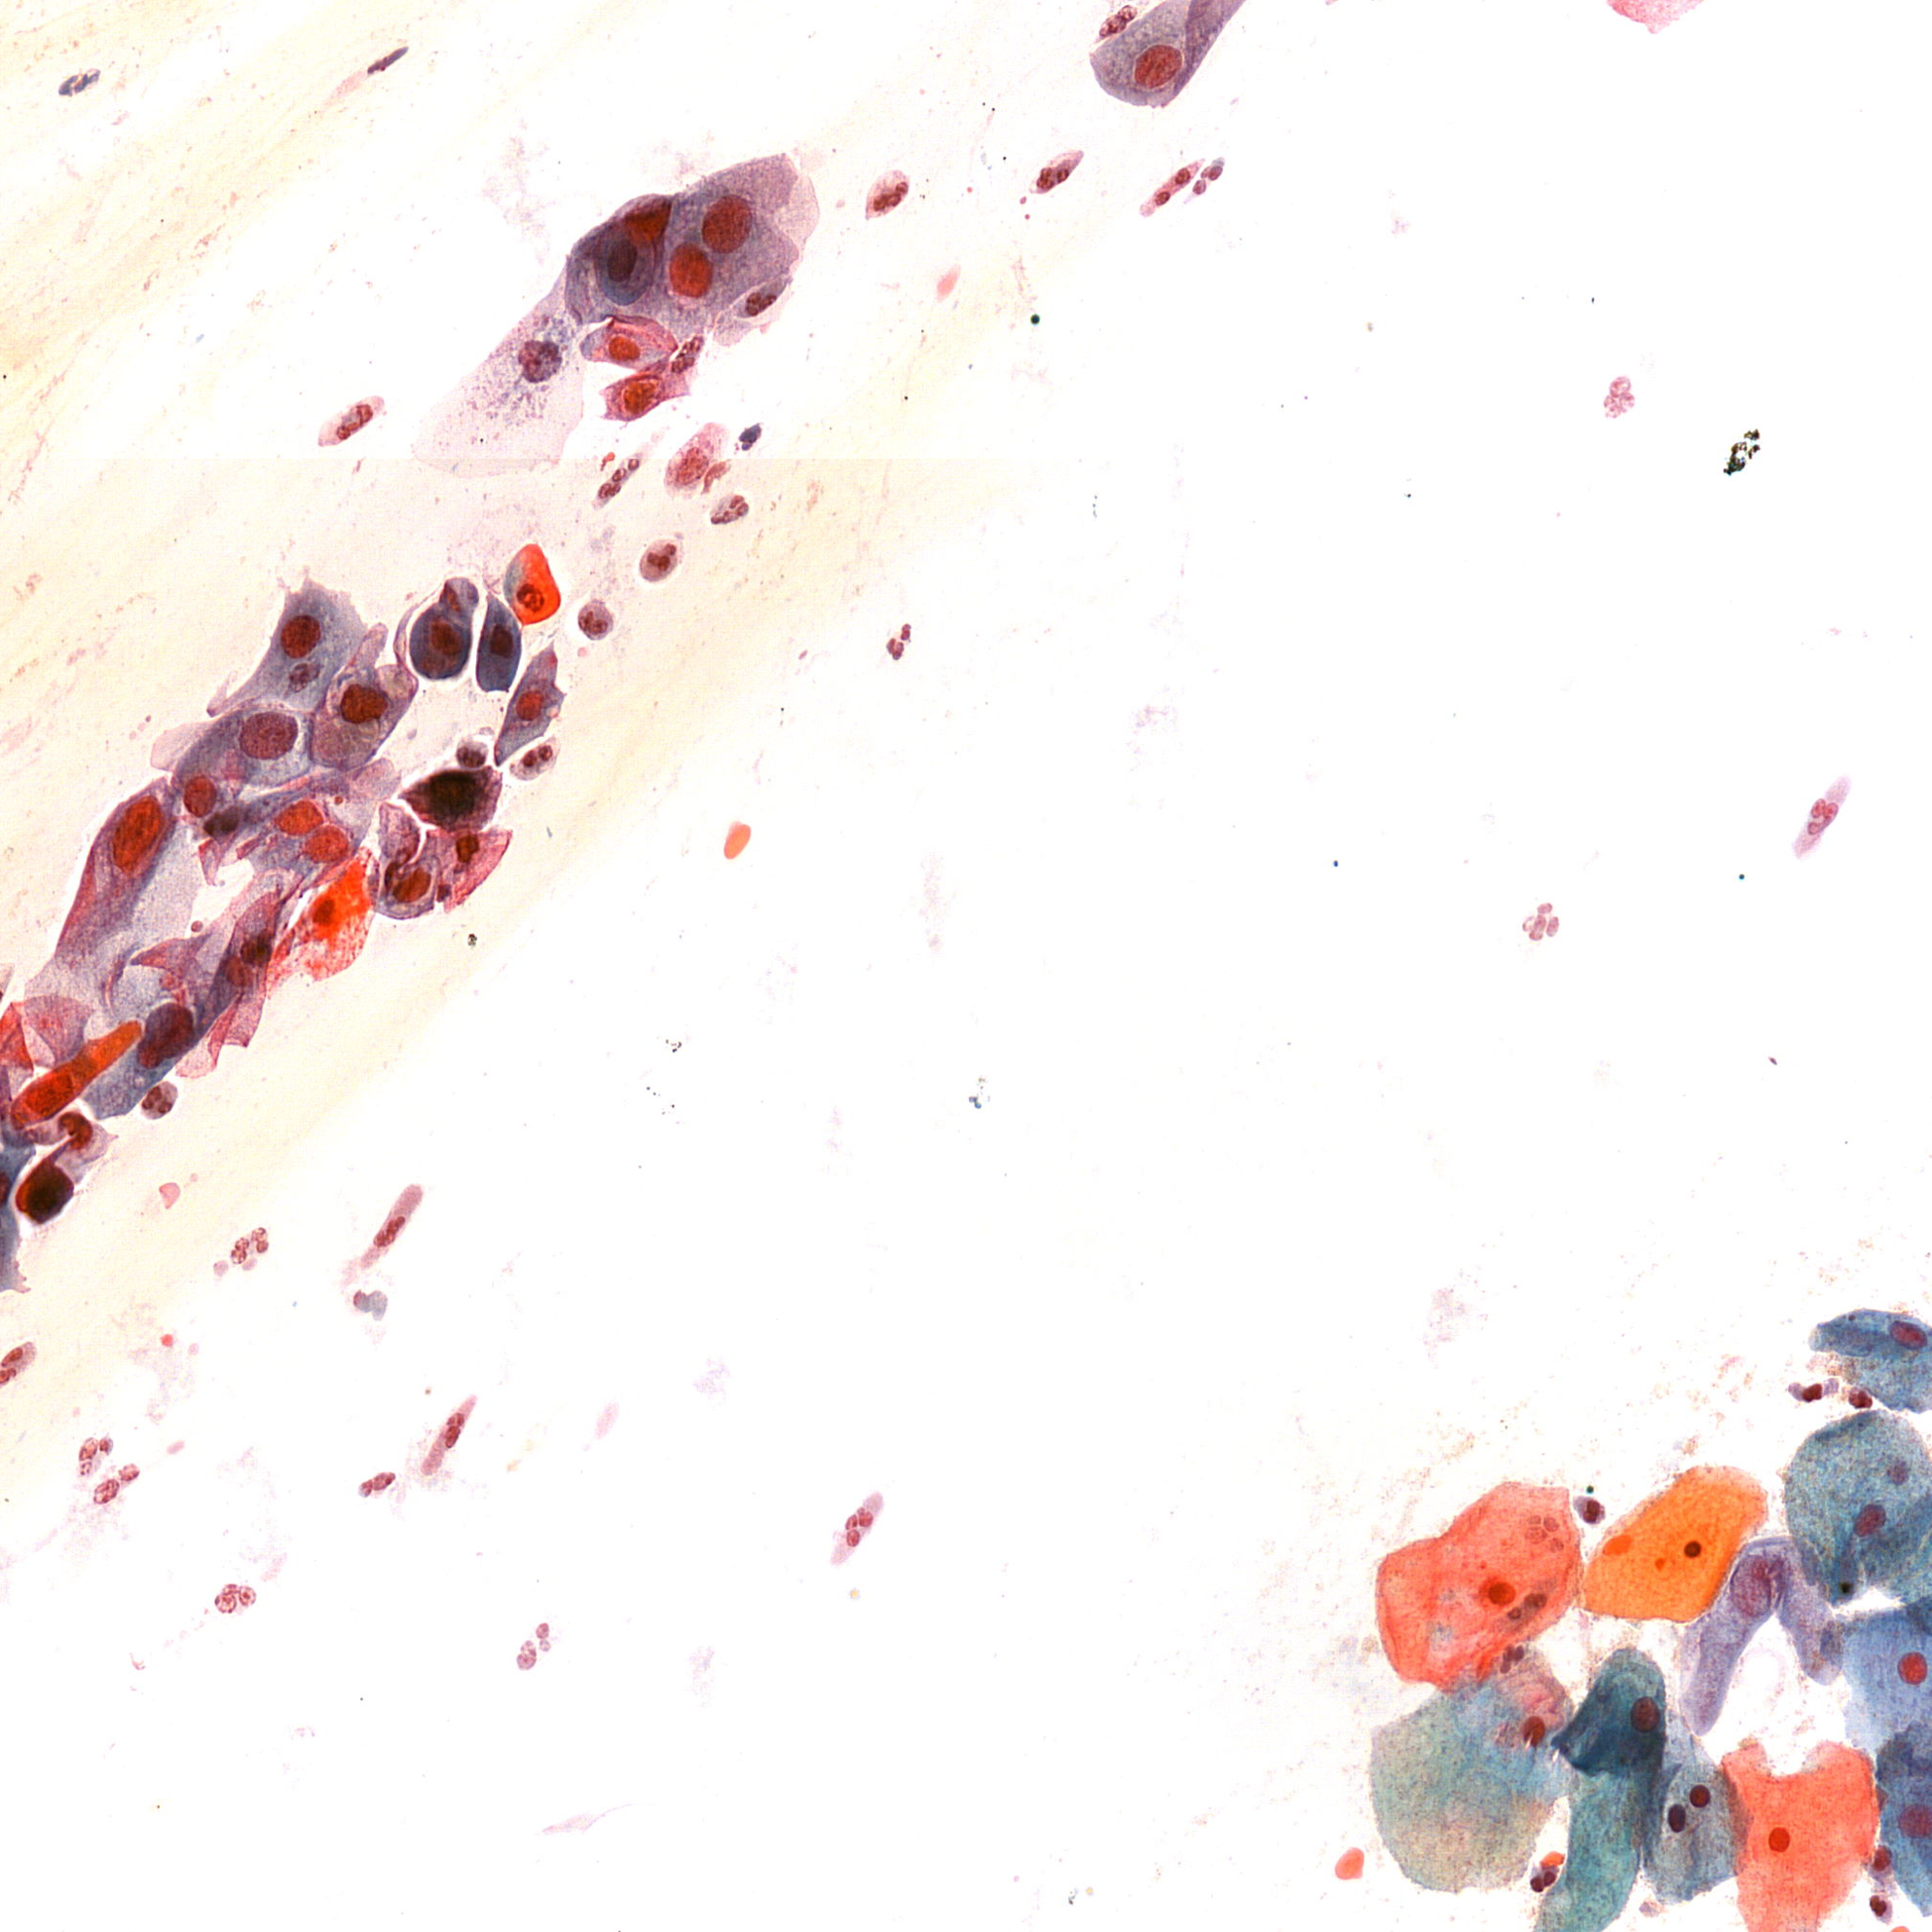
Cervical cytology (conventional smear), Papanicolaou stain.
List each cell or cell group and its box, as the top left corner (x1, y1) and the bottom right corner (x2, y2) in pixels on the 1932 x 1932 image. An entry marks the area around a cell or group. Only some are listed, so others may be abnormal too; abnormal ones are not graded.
Abnormal epithelial cells: x1=997, y1=0, x2=1323, y2=197; x1=418, y1=65, x2=899, y2=492; x1=18, y1=882, x2=239, y2=1113; x1=124, y1=919, x2=343, y2=1132